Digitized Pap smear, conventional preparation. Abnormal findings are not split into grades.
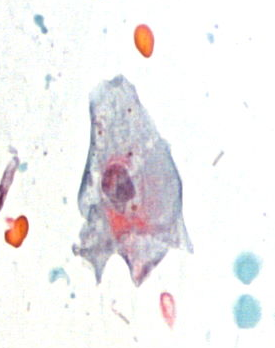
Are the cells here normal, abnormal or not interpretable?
Classified as normal cells (NILM).